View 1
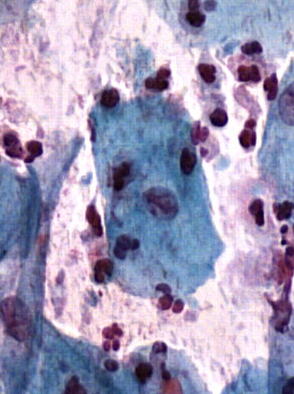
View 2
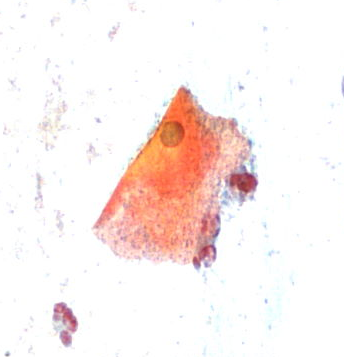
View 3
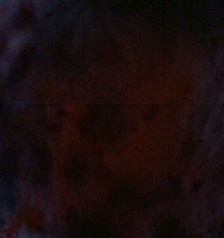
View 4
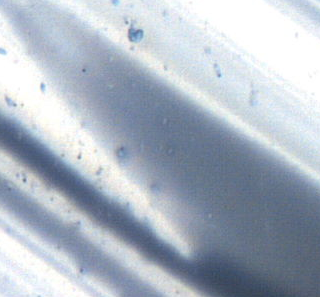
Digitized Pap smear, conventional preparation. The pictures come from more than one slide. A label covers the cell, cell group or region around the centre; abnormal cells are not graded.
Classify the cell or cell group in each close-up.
View 1: negative for intraepithelial lesion or malignancy (NILM)
View 2: negative for intraepithelial lesion or malignancy (NILM)
View 3: unsuitable for assessment
View 4: unsuitable for assessment